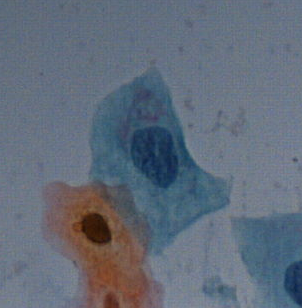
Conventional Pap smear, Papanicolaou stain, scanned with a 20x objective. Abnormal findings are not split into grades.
Epithelial cell abnormality.